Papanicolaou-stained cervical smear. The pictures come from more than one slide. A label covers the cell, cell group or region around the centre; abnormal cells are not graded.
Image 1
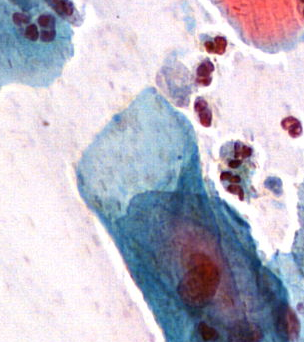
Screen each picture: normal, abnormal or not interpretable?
Seen here: negative for intraepithelial lesion or malignancy (NILM).
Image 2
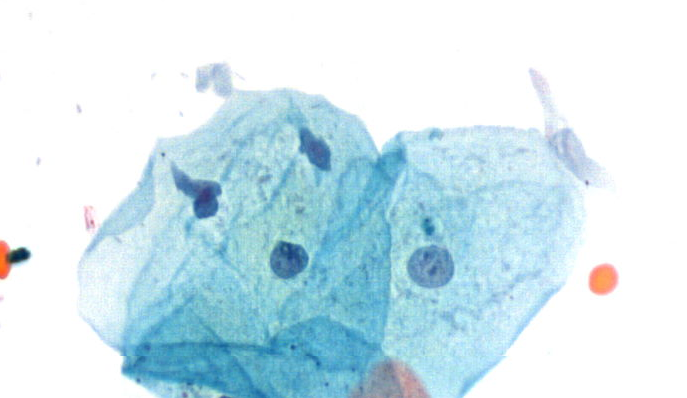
Read as negative for intraepithelial lesion or malignancy (NILM).